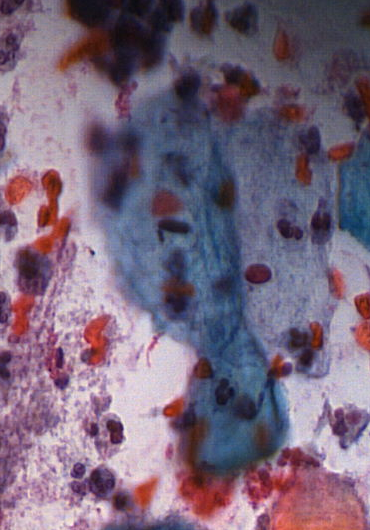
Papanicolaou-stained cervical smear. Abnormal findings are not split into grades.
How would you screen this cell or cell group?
Read as no epithelial abnormality (NILM).